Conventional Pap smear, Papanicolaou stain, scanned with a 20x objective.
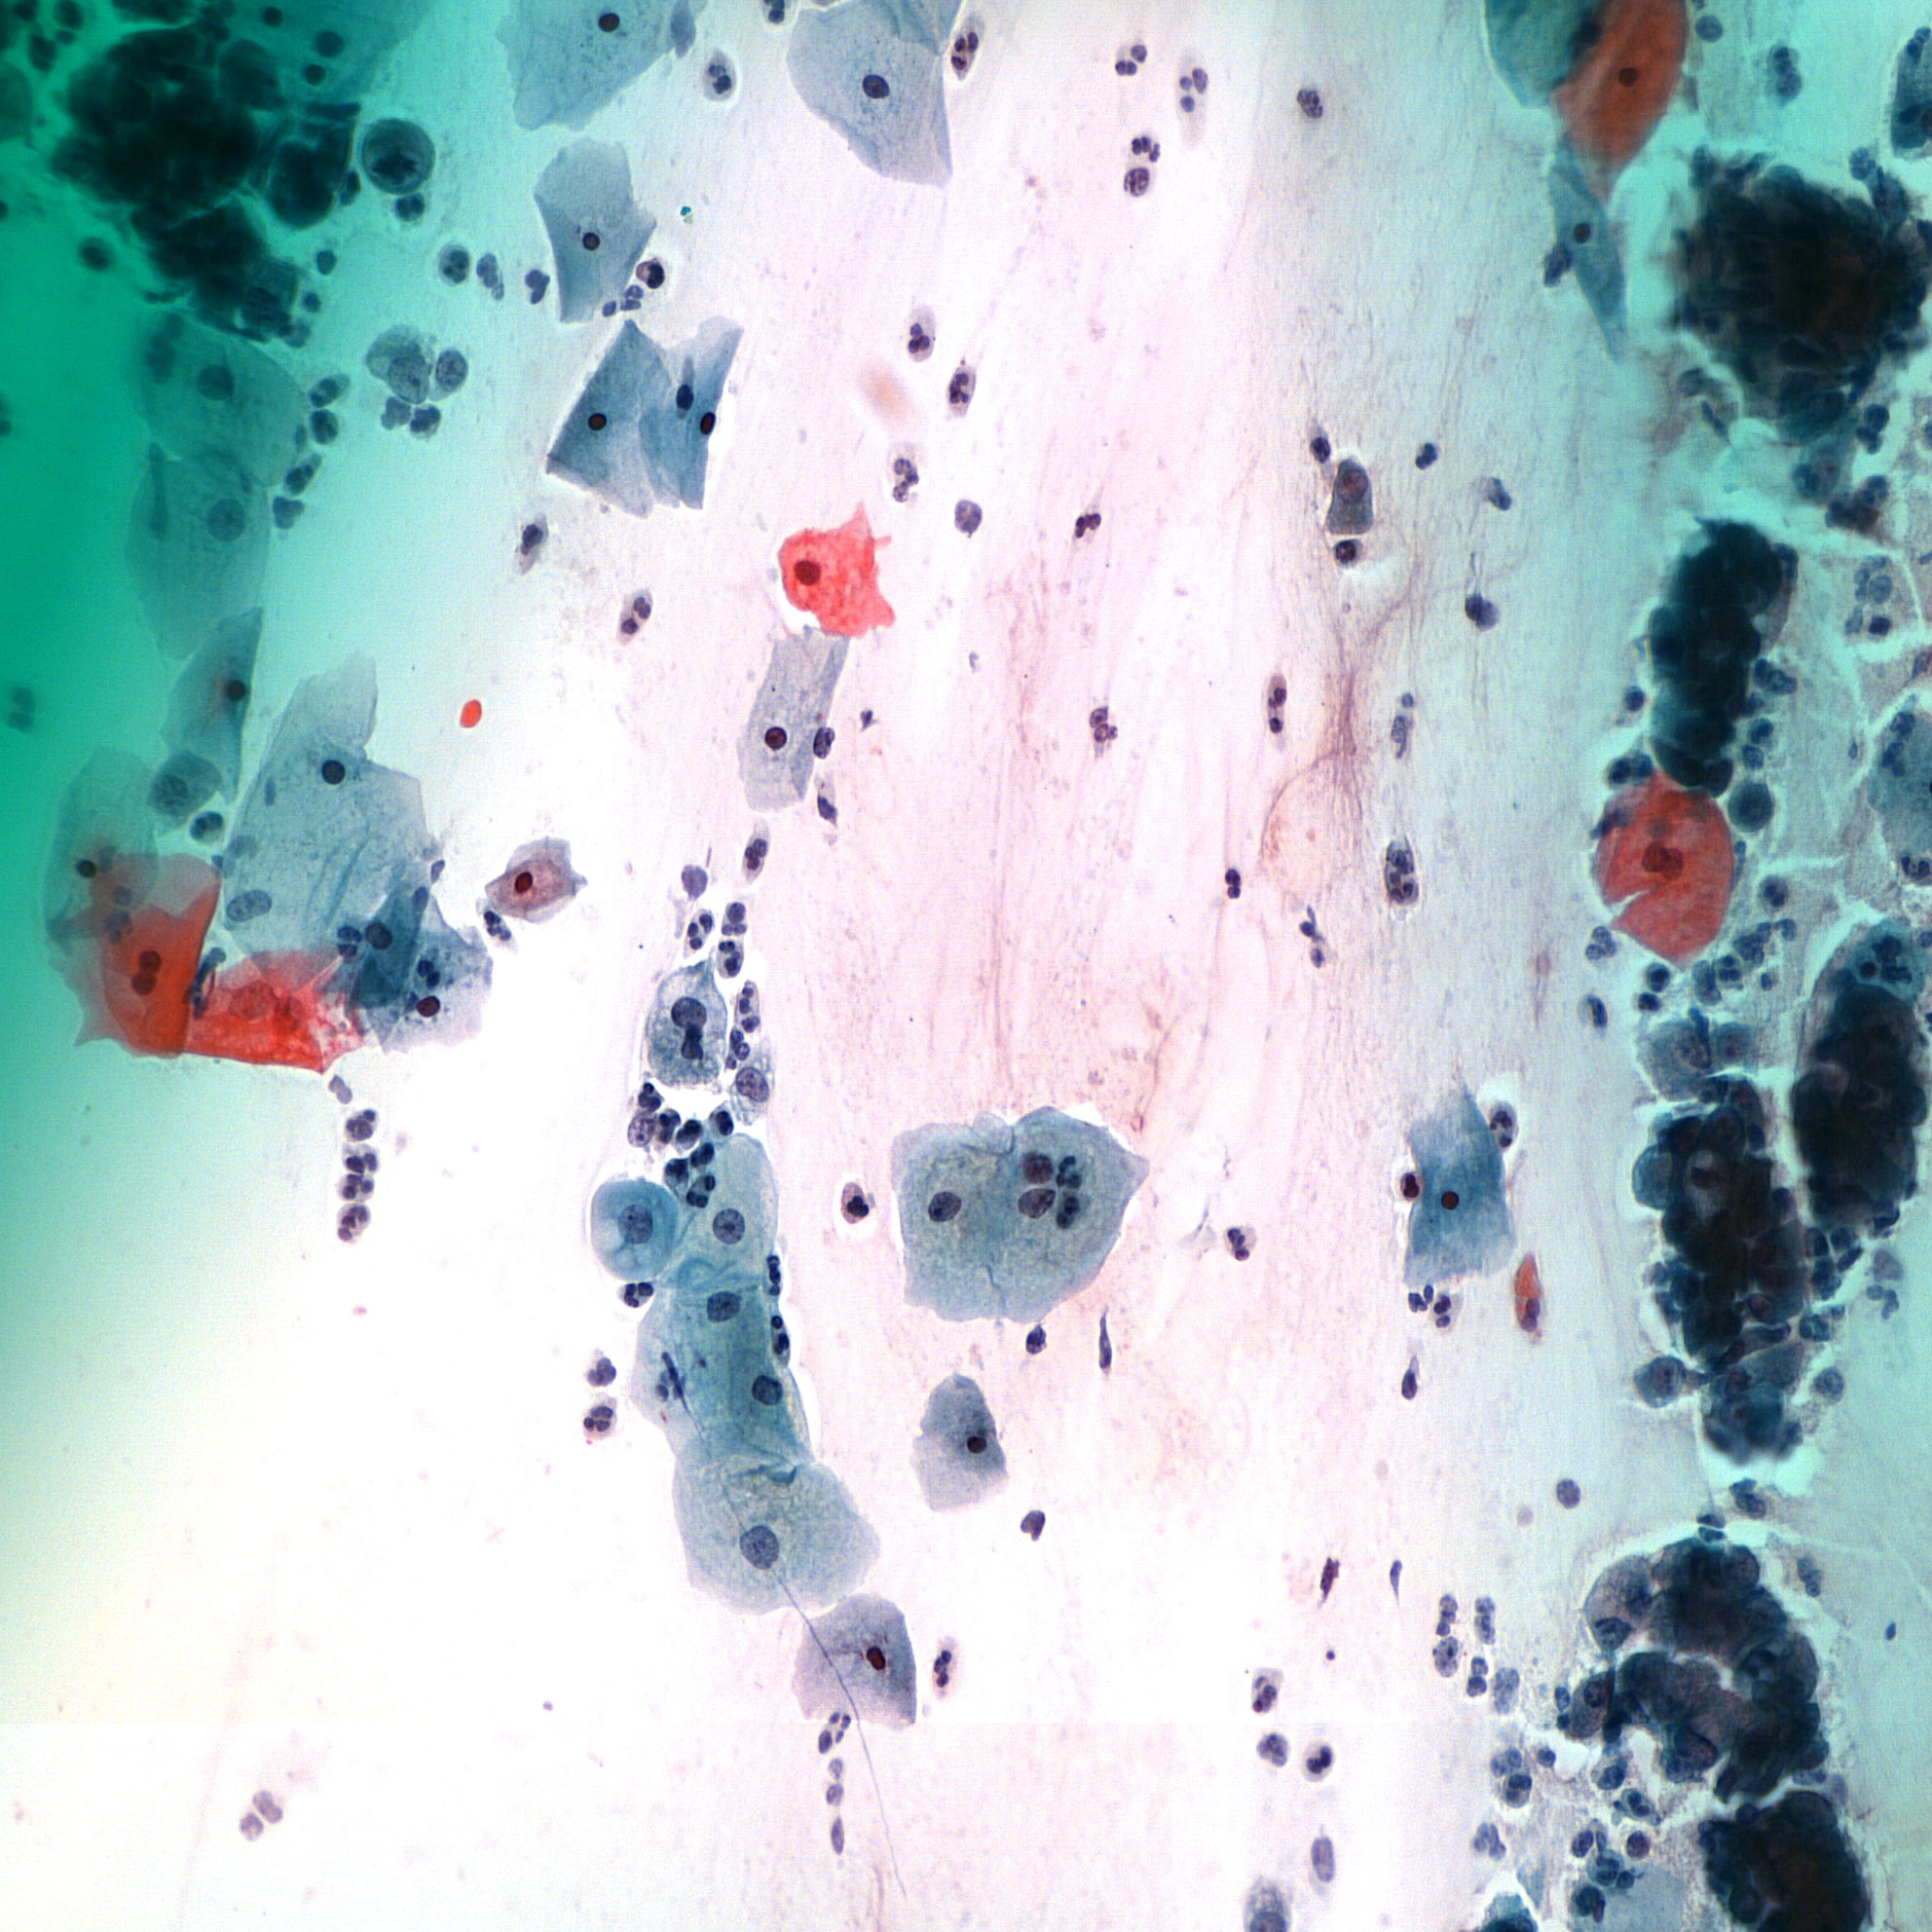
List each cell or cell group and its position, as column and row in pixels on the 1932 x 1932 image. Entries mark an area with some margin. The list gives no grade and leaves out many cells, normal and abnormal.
1. Normal cells (NILM): column 871, row 110
2. Normal cells (NILM): column 590, row 234
3. Normal cells (NILM): column 632, row 418
4. Normal cells (NILM): column 836, row 579
5. Normal cells (NILM): column 549, row 865
6. Normal cells (NILM): column 1459, row 1195
7. Normal cells (NILM): column 971, row 1231
8. Normal cells (NILM): column 1707, row 1661
9. Normal cells (NILM): column 859, row 1664
10. Epithelial cell abnormality: column 1775, row 1869